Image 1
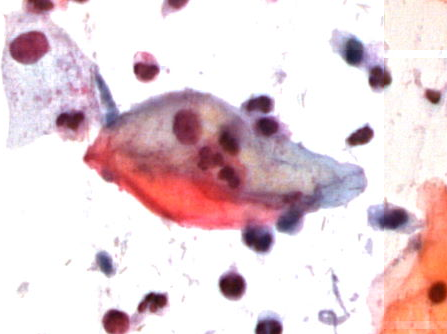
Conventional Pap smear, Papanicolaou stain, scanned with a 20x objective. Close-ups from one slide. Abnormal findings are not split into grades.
Screening result: negative for intraepithelial lesion or malignancy (NILM)
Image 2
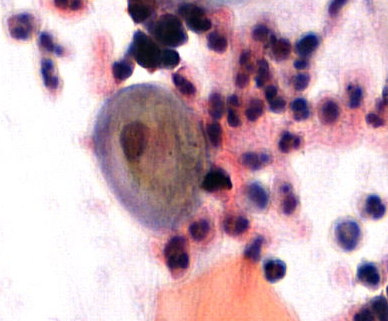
Screening result: negative for intraepithelial lesion or malignancy (NILM)
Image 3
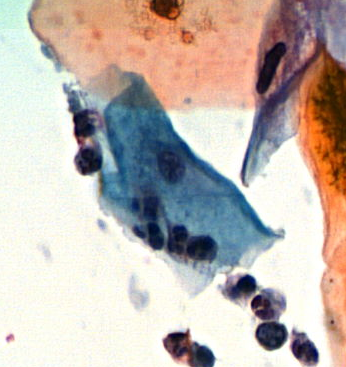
Screening result: negative for intraepithelial lesion or malignancy (NILM)